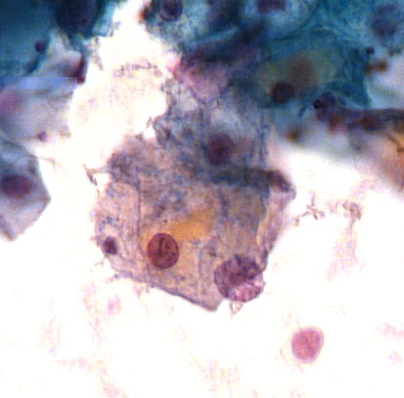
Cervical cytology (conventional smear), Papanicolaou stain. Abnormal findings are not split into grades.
Normal cells (NILM).